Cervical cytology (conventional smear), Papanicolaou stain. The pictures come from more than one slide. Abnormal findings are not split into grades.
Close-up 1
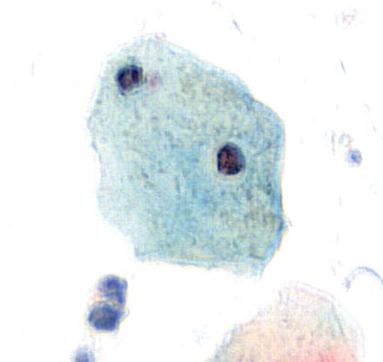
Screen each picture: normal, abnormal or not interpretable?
Normal cells (NILM).
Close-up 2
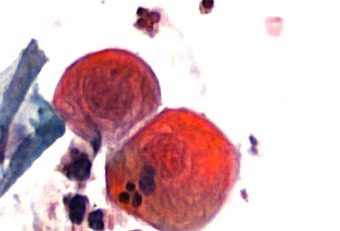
Interpretation: abnormal epithelial cells.
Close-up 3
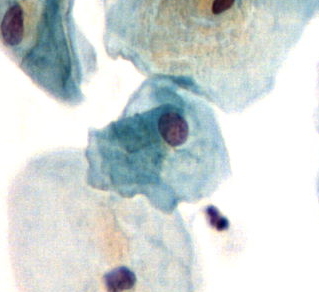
Interpretation: normal cells (NILM).
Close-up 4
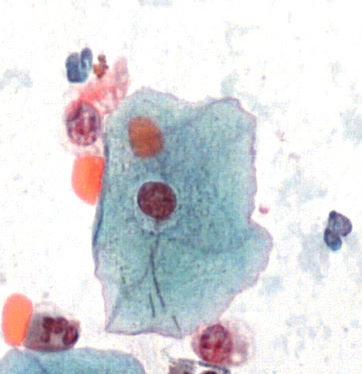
Read as normal cells (NILM).